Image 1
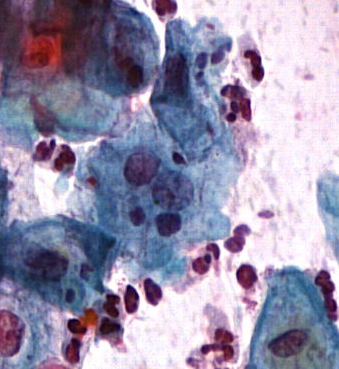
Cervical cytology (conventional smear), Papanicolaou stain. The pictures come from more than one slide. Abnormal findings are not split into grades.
Classified as epithelial cell abnormality.
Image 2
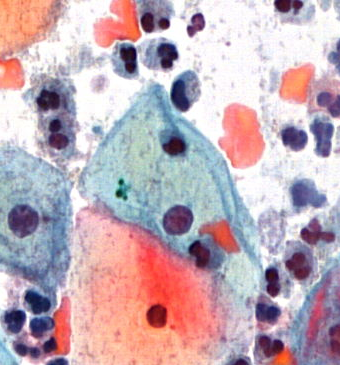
No epithelial abnormality (NILM).
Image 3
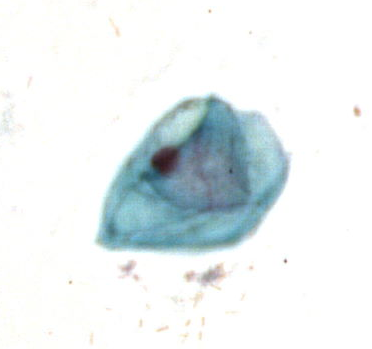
Seen here: no epithelial abnormality (NILM).